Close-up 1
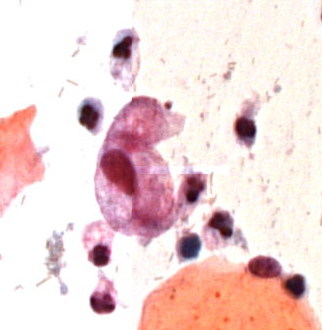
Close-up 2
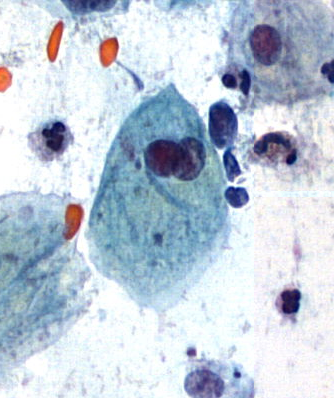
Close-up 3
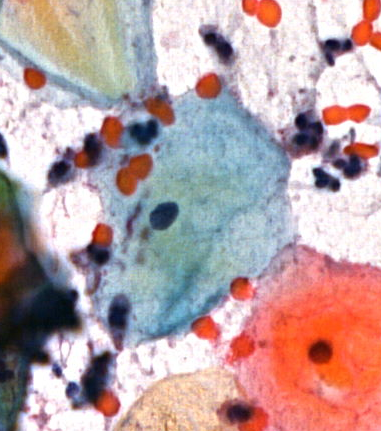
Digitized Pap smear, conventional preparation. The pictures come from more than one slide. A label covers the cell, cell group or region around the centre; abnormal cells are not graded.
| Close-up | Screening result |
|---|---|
| 1 | abnormal cells (epithelial cell abnormality) |
| 2 | abnormal cells (epithelial cell abnormality) |
| 3 | normal cells (NILM) |